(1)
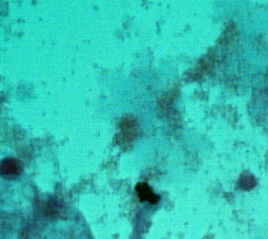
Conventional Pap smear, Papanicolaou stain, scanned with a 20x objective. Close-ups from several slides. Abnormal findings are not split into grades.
Read as not interpretable.
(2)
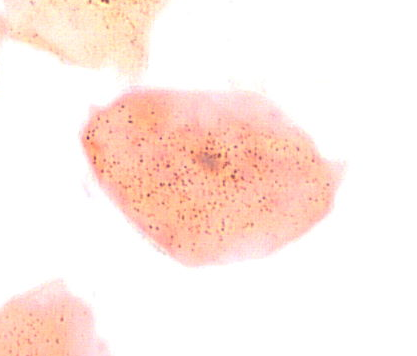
Interpretation: not interpretable.
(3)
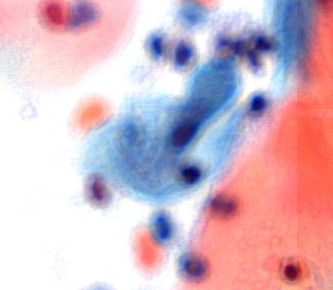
Read as not interpretable.
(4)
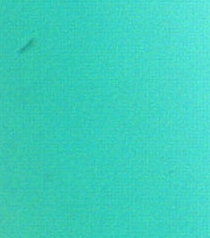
Read as not interpretable.